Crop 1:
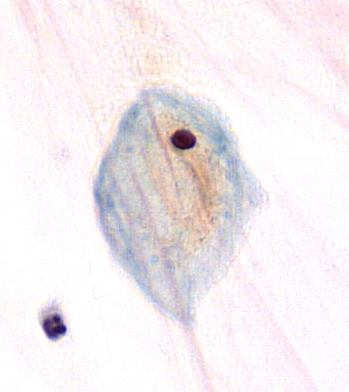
Papanicolaou-stained cervical smear.
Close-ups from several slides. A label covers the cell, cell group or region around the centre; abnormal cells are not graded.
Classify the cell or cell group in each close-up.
Seen here: negative for intraepithelial lesion or malignancy (NILM).
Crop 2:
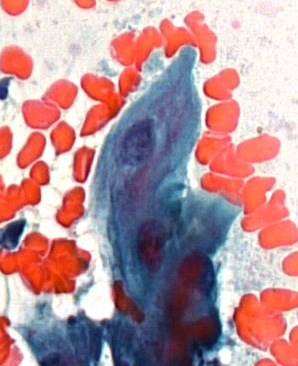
Abnormal cells (epithelial cell abnormality).
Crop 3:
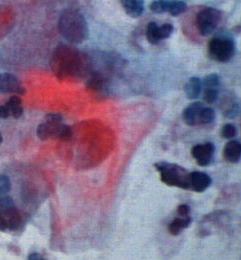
Classified as abnormal cells (epithelial cell abnormality).
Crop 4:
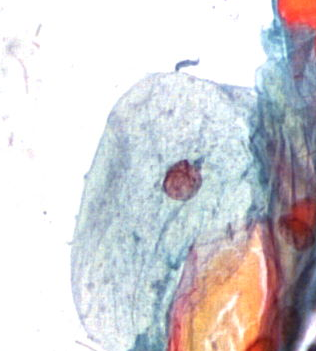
Seen here: negative for intraepithelial lesion or malignancy (NILM).